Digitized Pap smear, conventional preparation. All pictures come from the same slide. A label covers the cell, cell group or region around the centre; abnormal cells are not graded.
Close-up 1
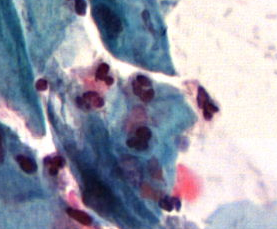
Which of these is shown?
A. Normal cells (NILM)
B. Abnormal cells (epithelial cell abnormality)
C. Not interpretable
A. Normal cells (NILM)
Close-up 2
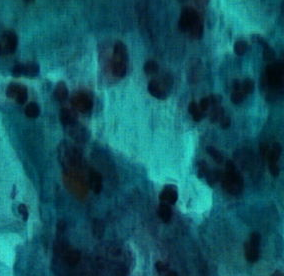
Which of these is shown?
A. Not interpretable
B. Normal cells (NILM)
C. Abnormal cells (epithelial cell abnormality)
A. Not interpretable